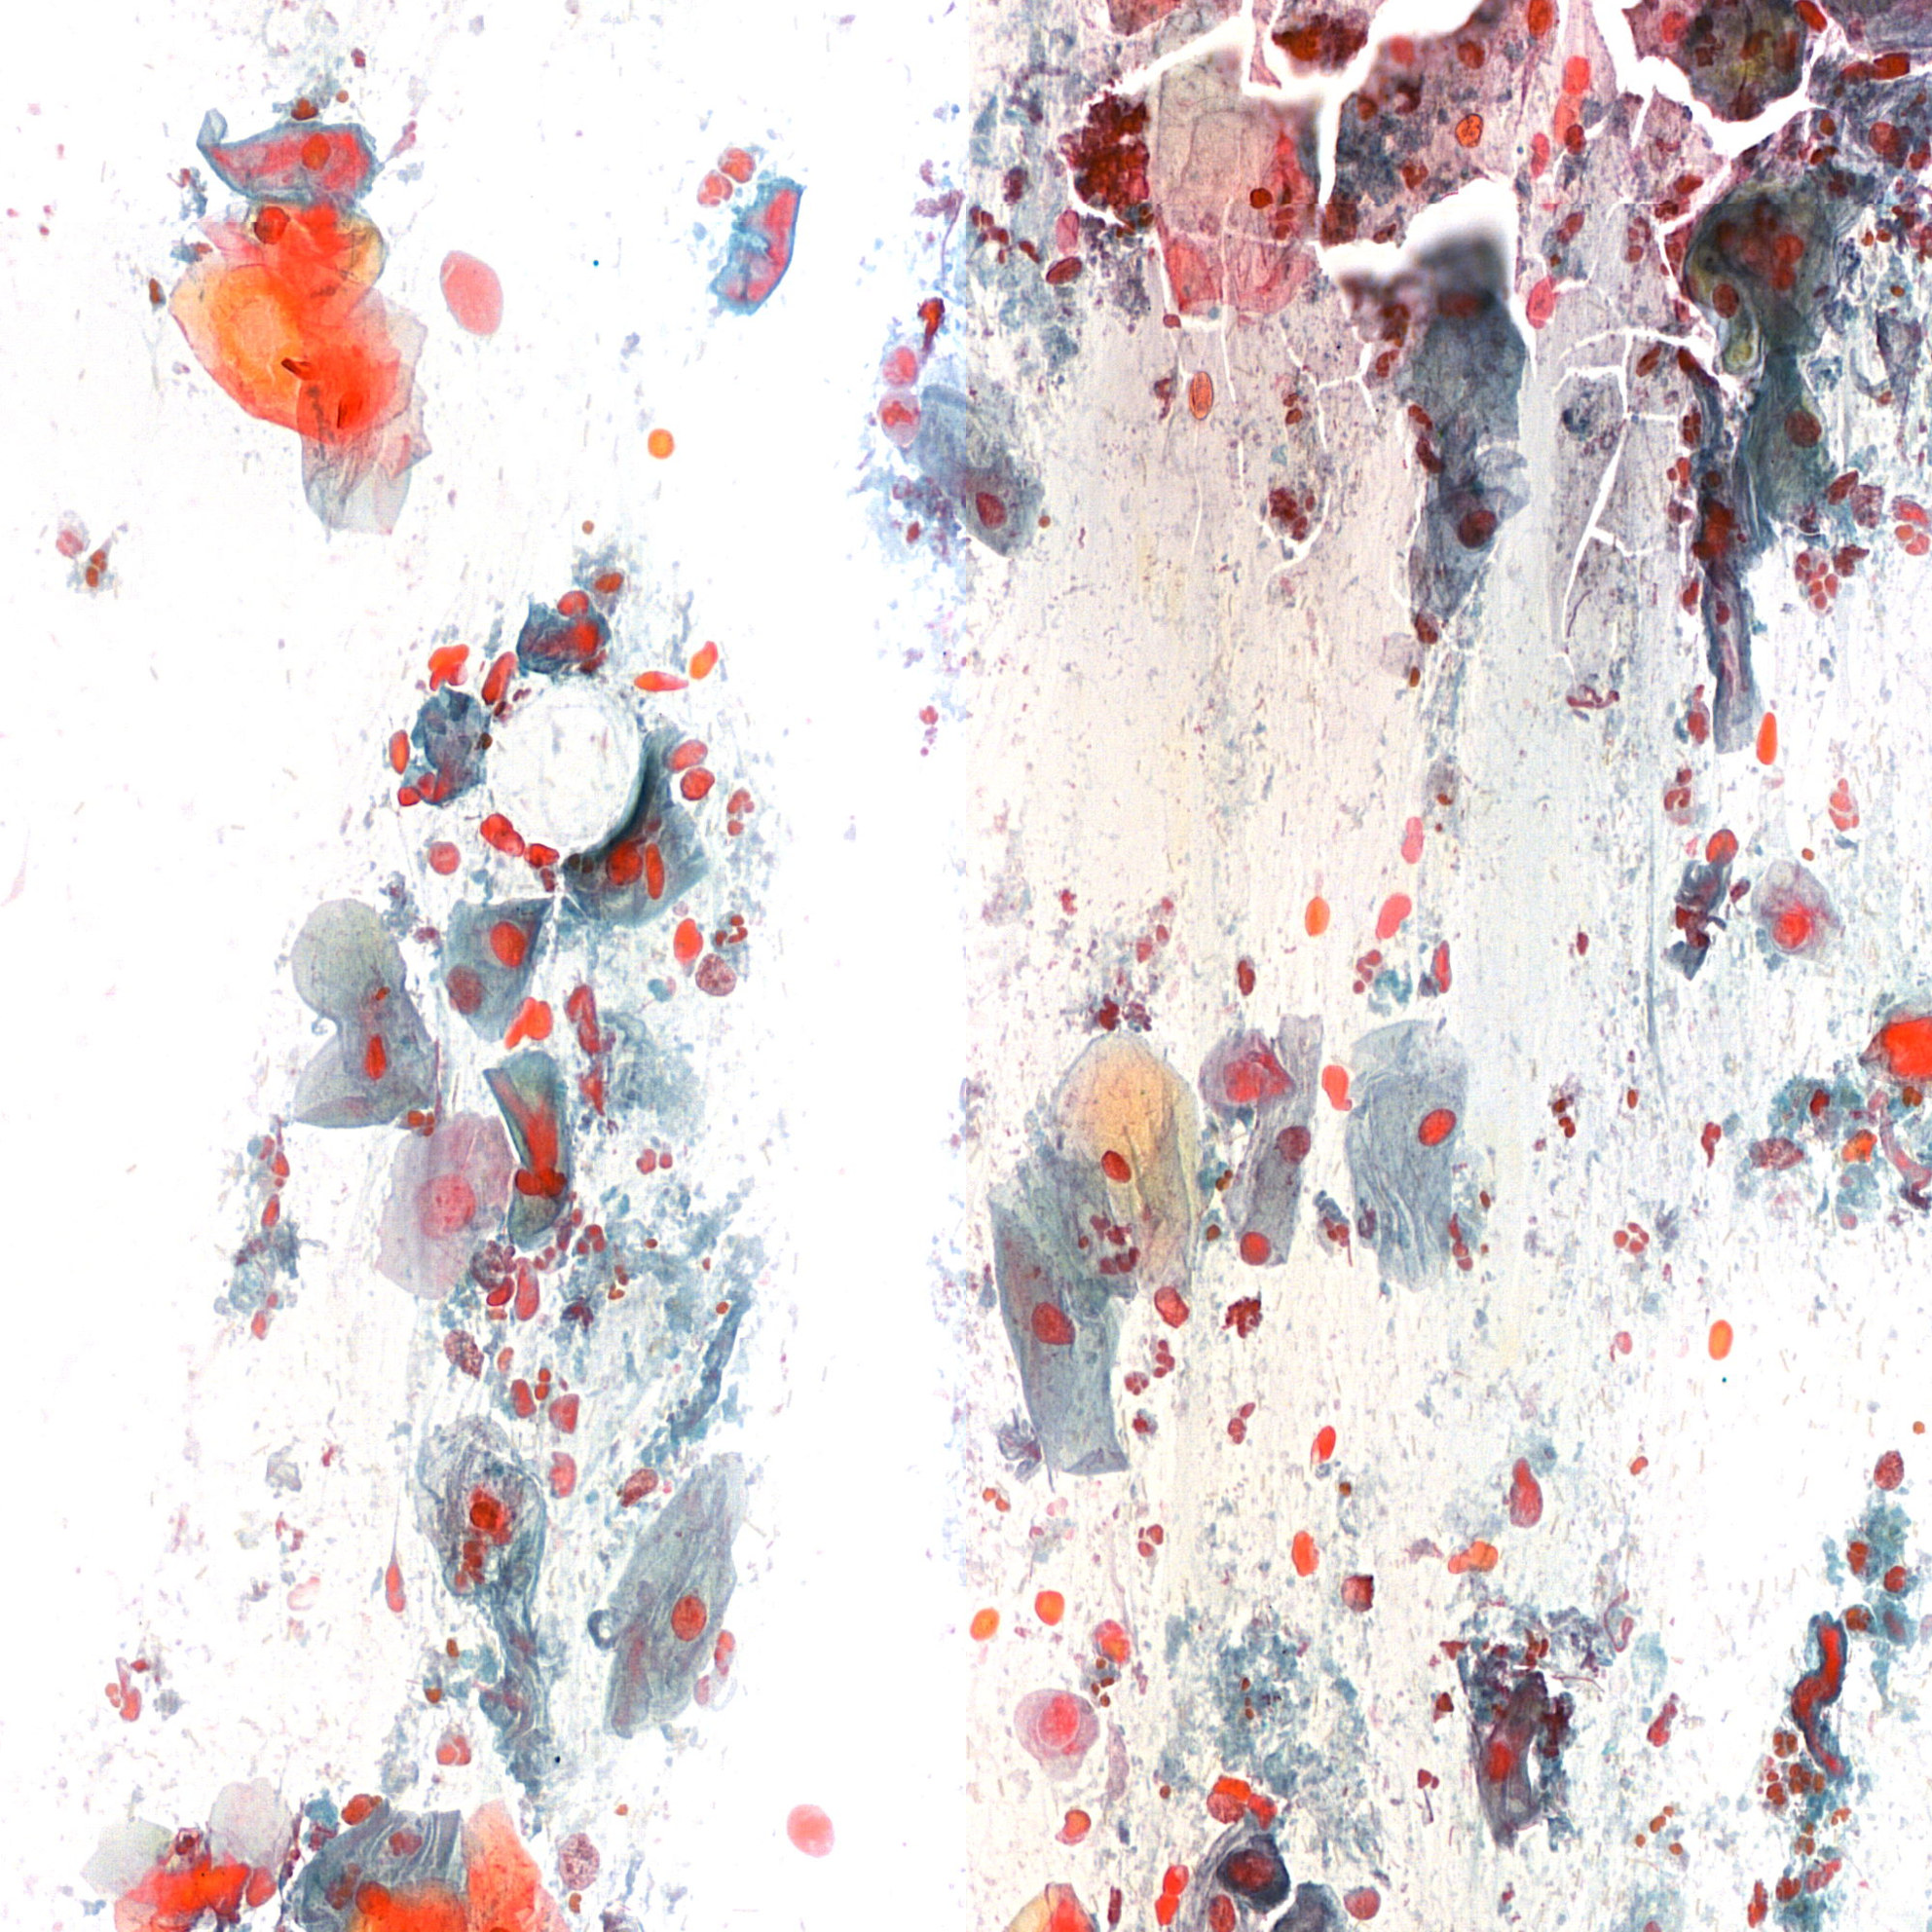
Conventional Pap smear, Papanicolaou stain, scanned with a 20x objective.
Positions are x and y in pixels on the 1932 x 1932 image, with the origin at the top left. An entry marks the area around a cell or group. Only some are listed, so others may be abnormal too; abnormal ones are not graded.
1. No epithelial abnormality (NILM): x=1430, y=137
2. No epithelial abnormality (NILM): x=672, y=1602